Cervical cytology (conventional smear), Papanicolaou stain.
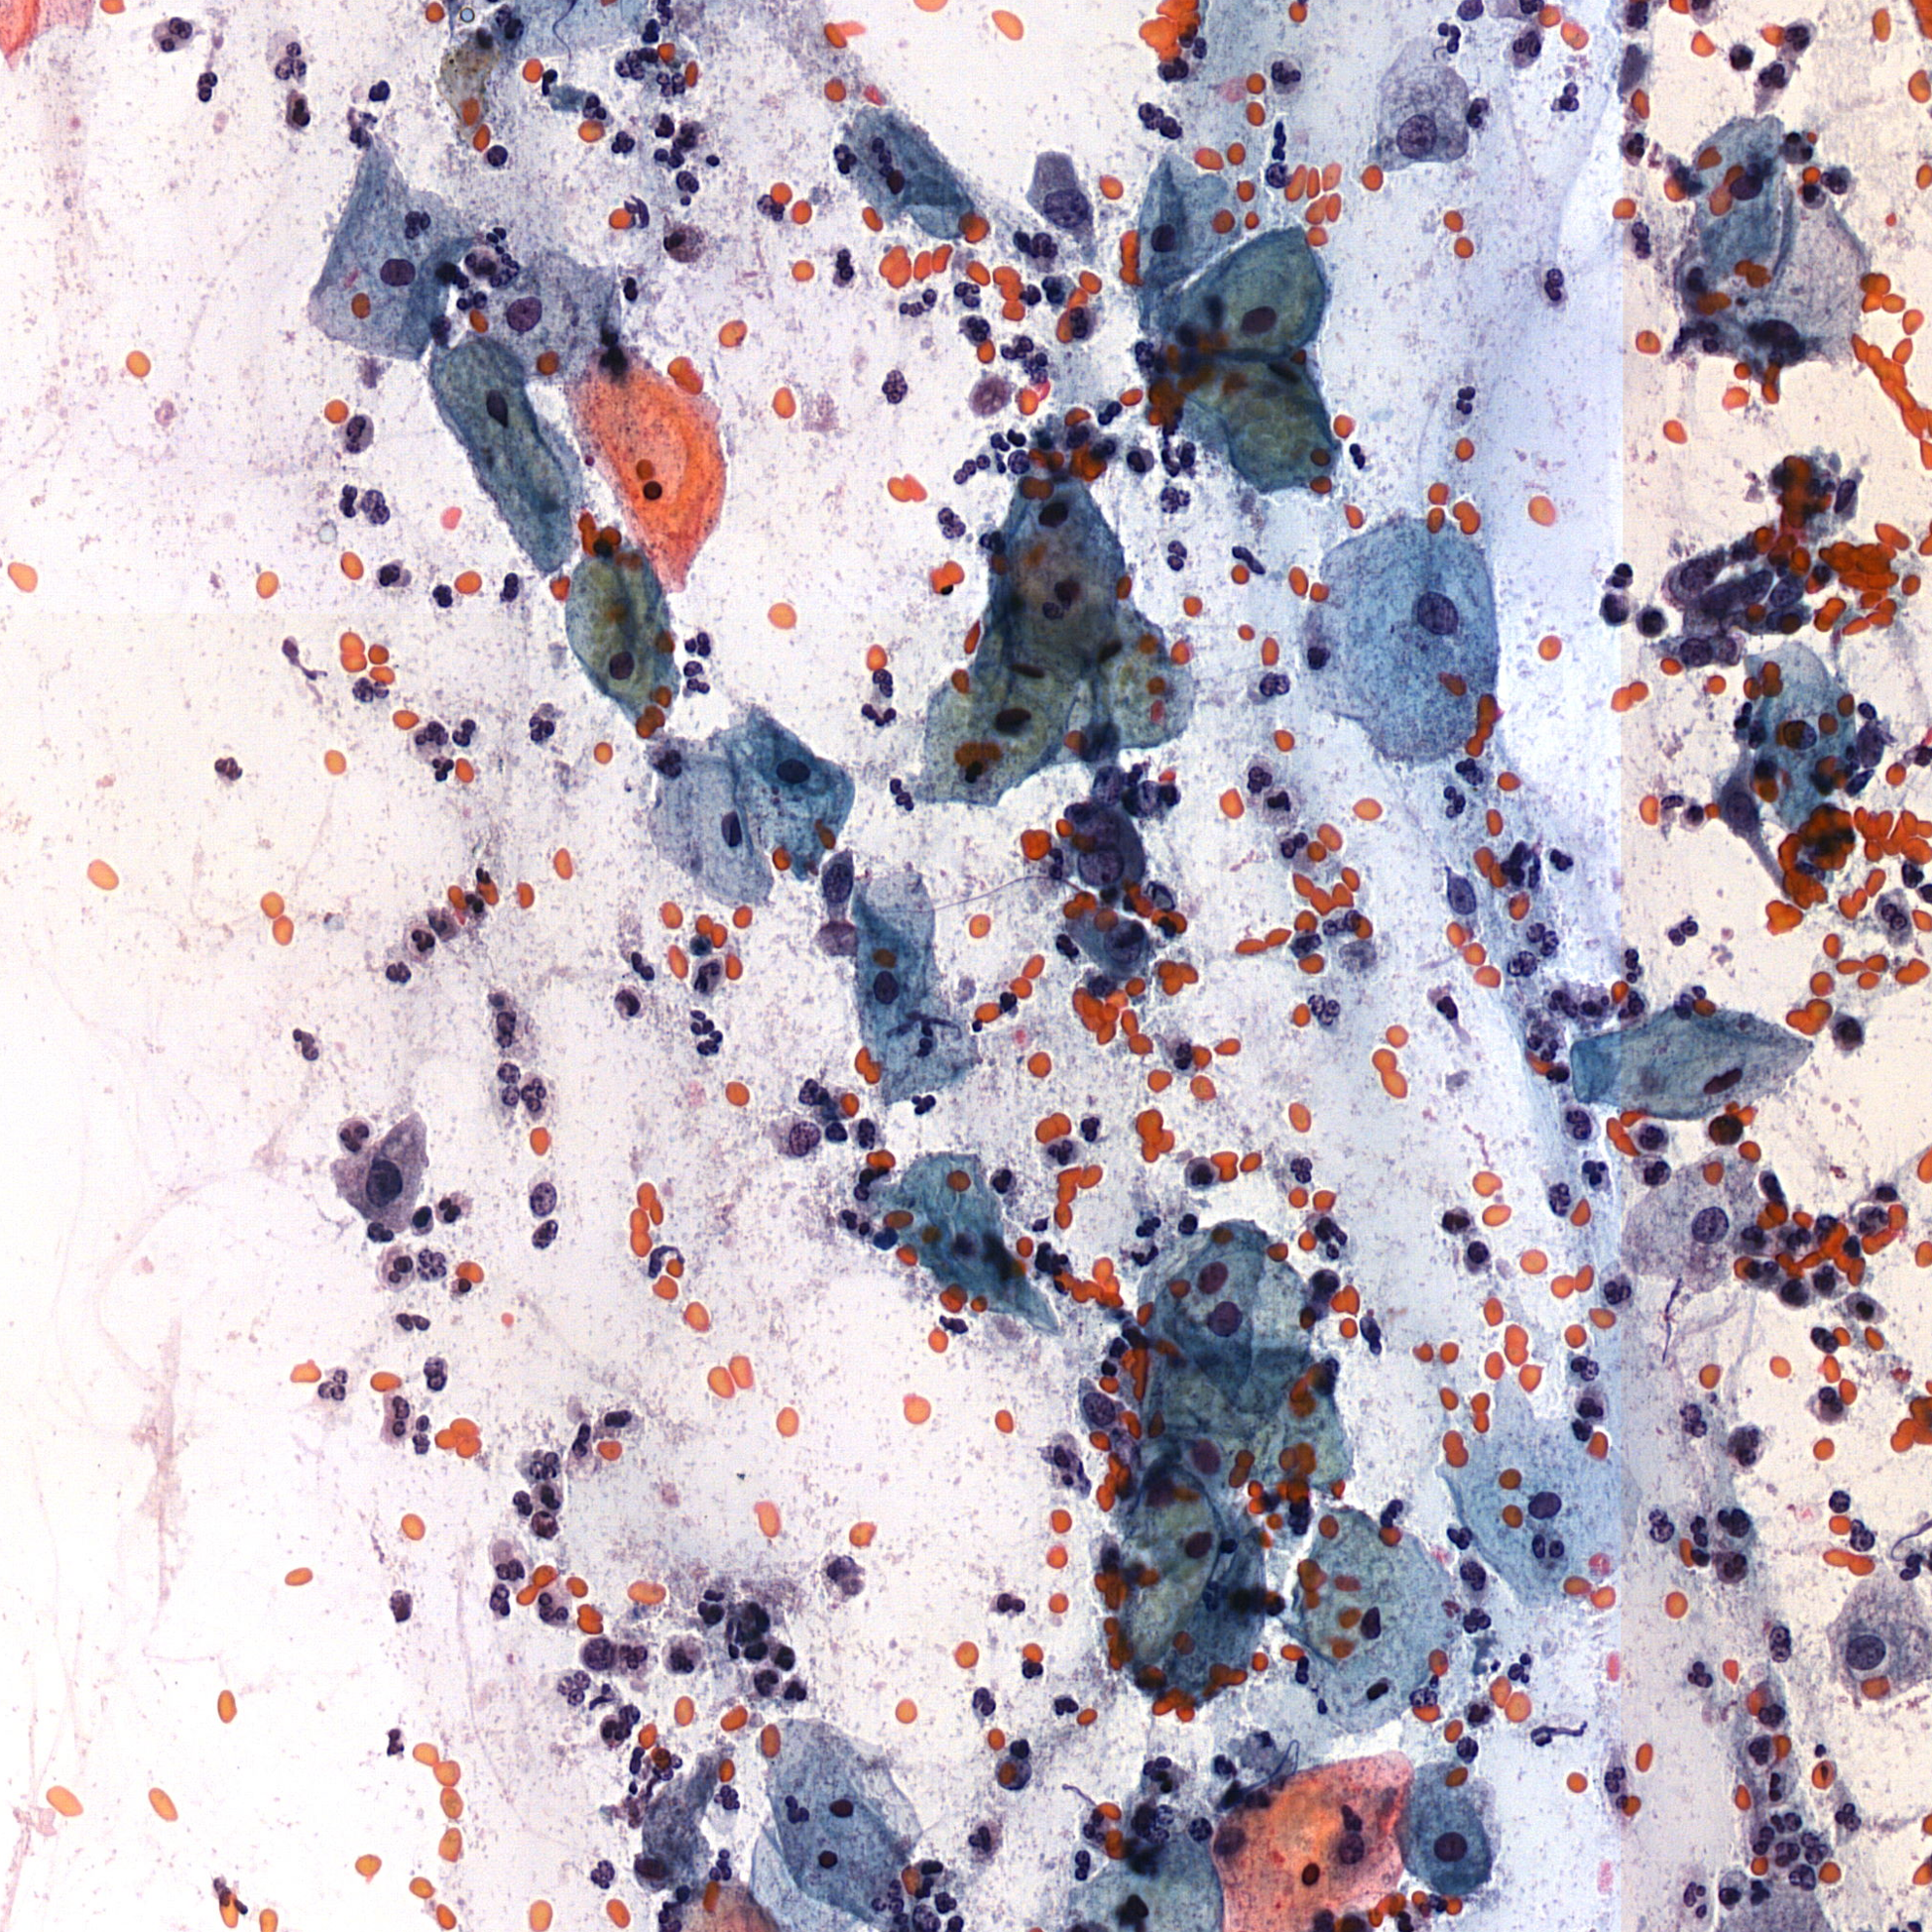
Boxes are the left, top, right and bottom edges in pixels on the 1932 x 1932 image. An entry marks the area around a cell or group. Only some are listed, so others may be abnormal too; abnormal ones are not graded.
Negative for intraepithelial lesion or malignancy (NILM): left=1656, top=570, right=1932, bottom=879; left=1206, top=1419, right=1548, bottom=1797
Not suitable for evaluation: left=365, top=0, right=739, bottom=143; left=1074, top=0, right=1365, bottom=199; left=758, top=30, right=1068, bottom=332; left=407, top=913, right=640, bottom=1126